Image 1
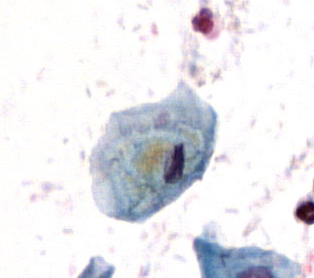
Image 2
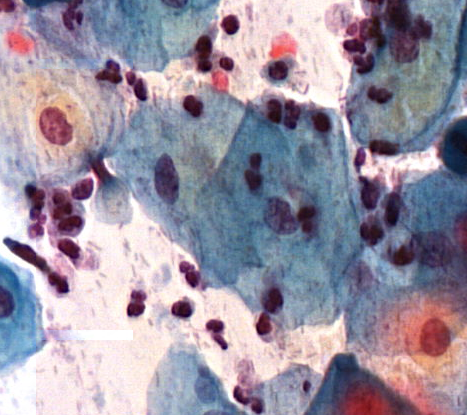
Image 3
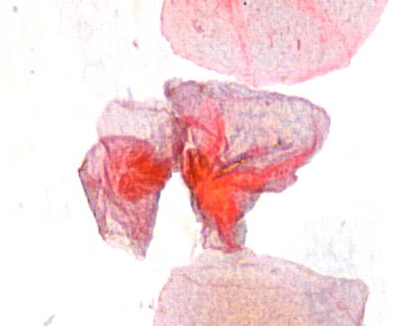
Conventional Pap smear, Papanicolaou stain, scanned with a 20x objective.
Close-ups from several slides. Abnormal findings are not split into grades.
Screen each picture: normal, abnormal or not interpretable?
Image 1: no epithelial abnormality (NILM)
Image 2: no epithelial abnormality (NILM)
Image 3: not interpretable